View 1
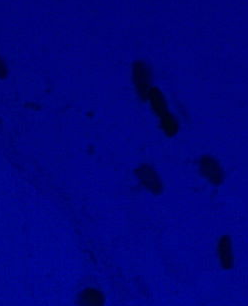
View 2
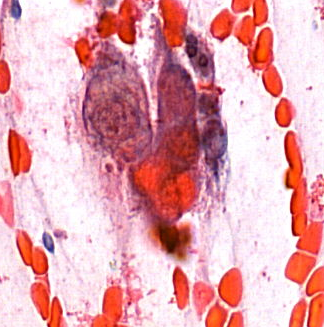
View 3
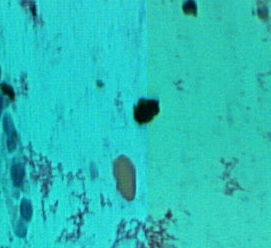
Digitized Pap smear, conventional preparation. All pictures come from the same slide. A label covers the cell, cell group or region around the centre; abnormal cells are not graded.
View 1: not interpretable
View 2: abnormal cells (epithelial cell abnormality)
View 3: not interpretable